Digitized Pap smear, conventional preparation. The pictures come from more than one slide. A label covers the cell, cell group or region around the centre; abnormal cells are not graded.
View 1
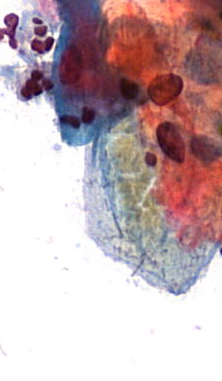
Screening result: normal cells (NILM)
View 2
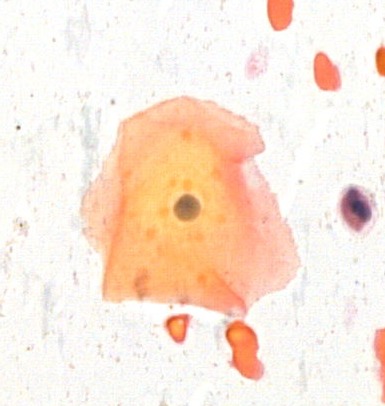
Screening result: normal cells (NILM)
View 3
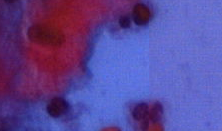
Screening result: not suitable for evaluation
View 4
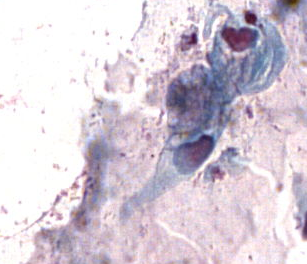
Screening result: not suitable for evaluation
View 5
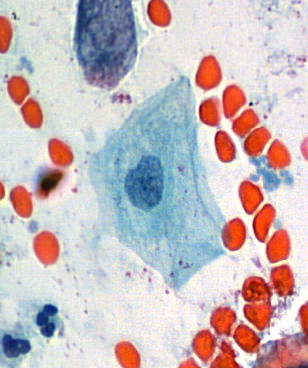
Screening result: normal cells (NILM)
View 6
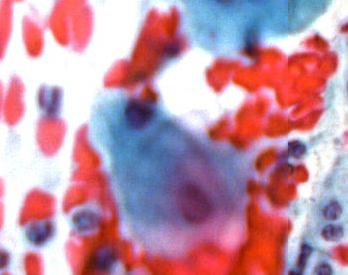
Screening result: not suitable for evaluation